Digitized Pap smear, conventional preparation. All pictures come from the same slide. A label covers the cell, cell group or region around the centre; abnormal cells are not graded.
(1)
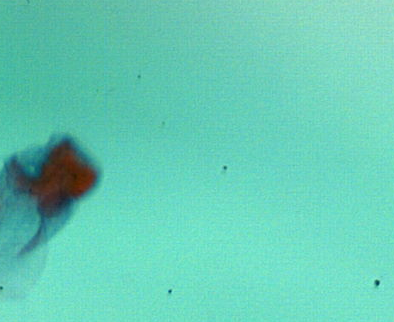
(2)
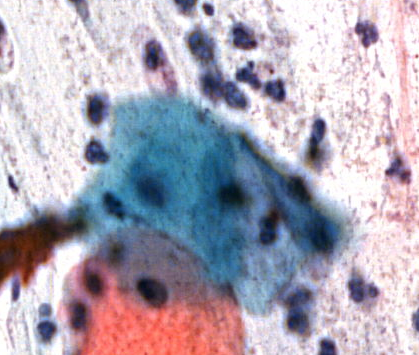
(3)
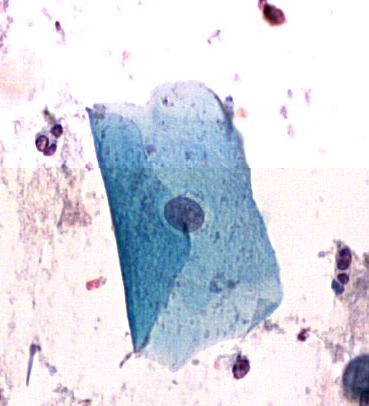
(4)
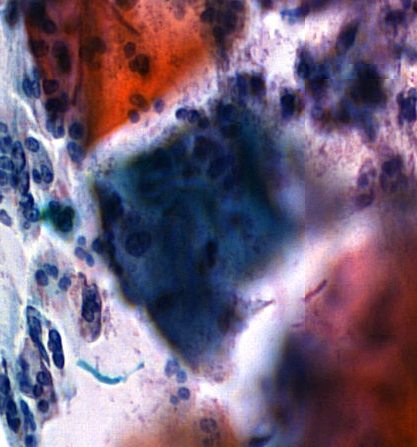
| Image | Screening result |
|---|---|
| 1 | unsuitable for assessment |
| 2 | no epithelial abnormality (NILM) |
| 3 | no epithelial abnormality (NILM) |
| 4 | unsuitable for assessment |